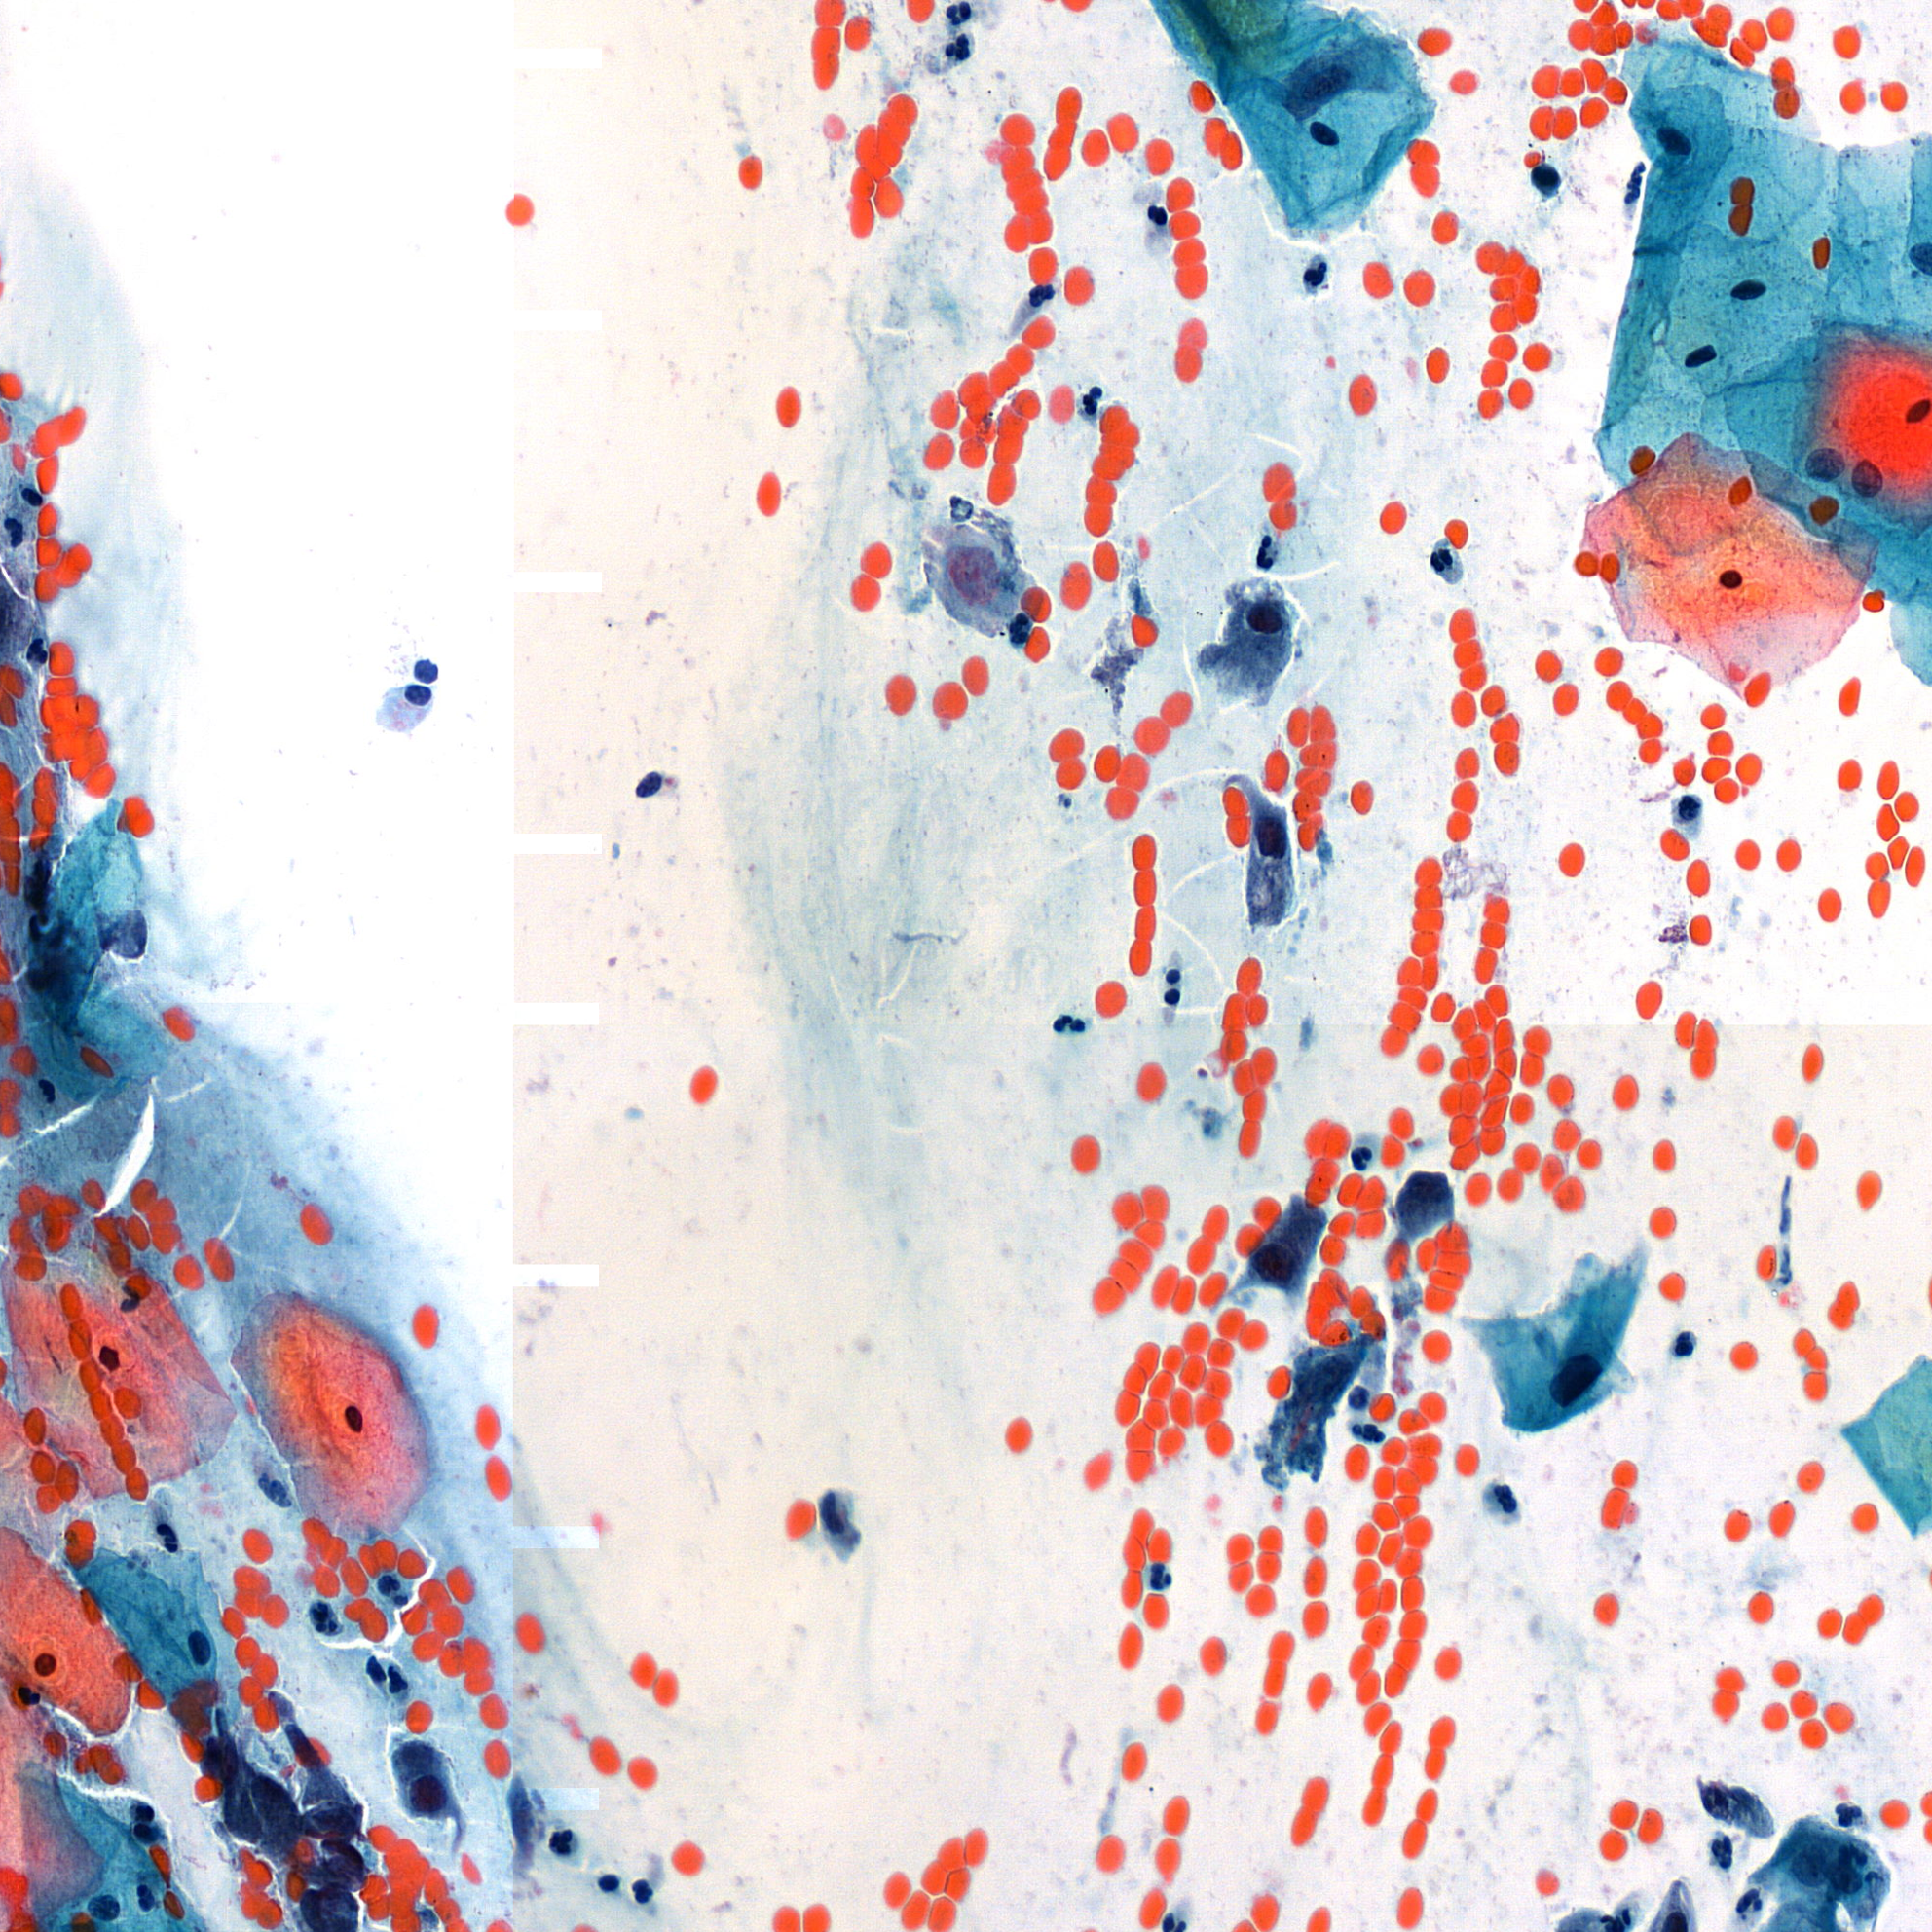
Digitized Pap smear, conventional preparation.
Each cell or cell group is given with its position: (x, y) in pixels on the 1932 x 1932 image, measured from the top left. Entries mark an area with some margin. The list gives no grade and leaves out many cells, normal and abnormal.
1. Normal cells (NILM): (1297, 155)
2. Not interpretable: (1024, 436)
3. Abnormal epithelial cells: (984, 578)
4. Normal cells (NILM): (364, 1328)
5. Normal cells (NILM): (66, 1627)
6. Normal cells (NILM): (190, 1662)